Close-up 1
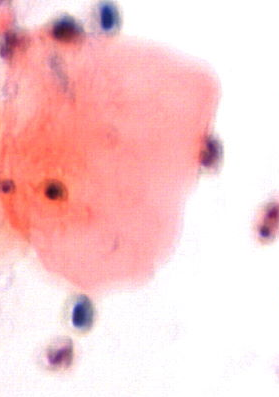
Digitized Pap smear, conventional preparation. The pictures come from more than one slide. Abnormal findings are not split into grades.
Interpretation: normal cells (NILM).
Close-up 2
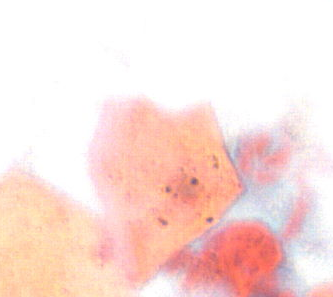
Not interpretable.
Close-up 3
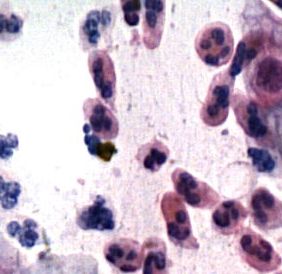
Seen here: not interpretable.
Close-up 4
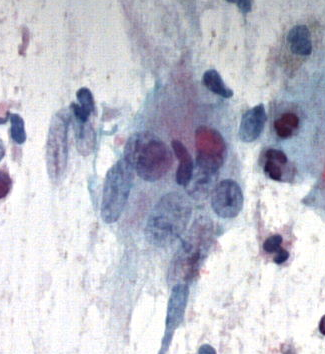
Interpretation: not interpretable.
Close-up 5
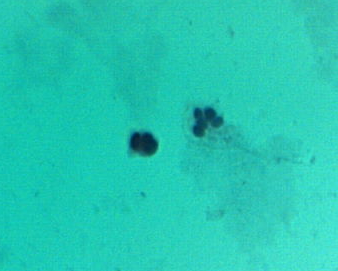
Read as not interpretable.